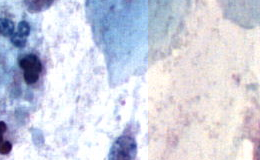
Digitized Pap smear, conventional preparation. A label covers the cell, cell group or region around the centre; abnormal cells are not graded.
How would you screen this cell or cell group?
Classified as not suitable for evaluation.